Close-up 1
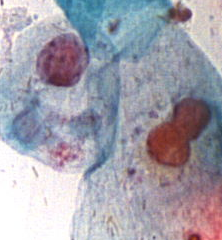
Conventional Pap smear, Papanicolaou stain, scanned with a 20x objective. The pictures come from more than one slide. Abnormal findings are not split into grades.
Read as epithelial cell abnormality.
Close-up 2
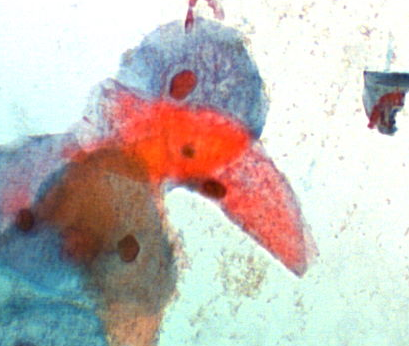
Seen here: no epithelial abnormality (NILM).
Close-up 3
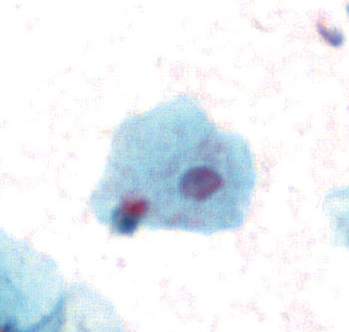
Read as no epithelial abnormality (NILM).
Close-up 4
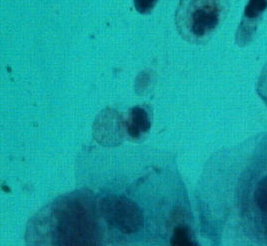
Classified as unsuitable for assessment.
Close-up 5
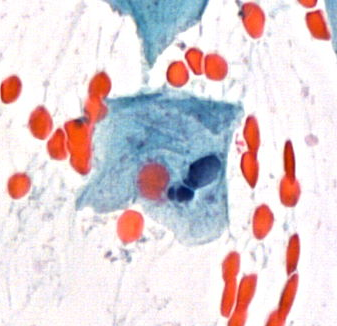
Seen here: no epithelial abnormality (NILM).
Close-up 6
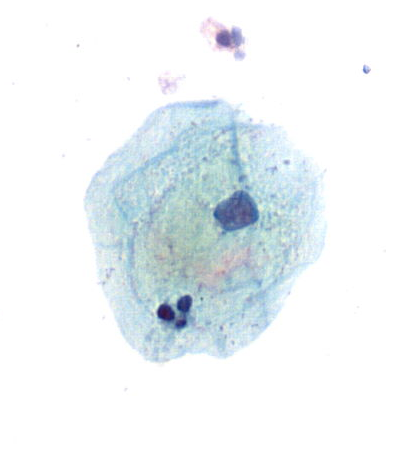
No epithelial abnormality (NILM).